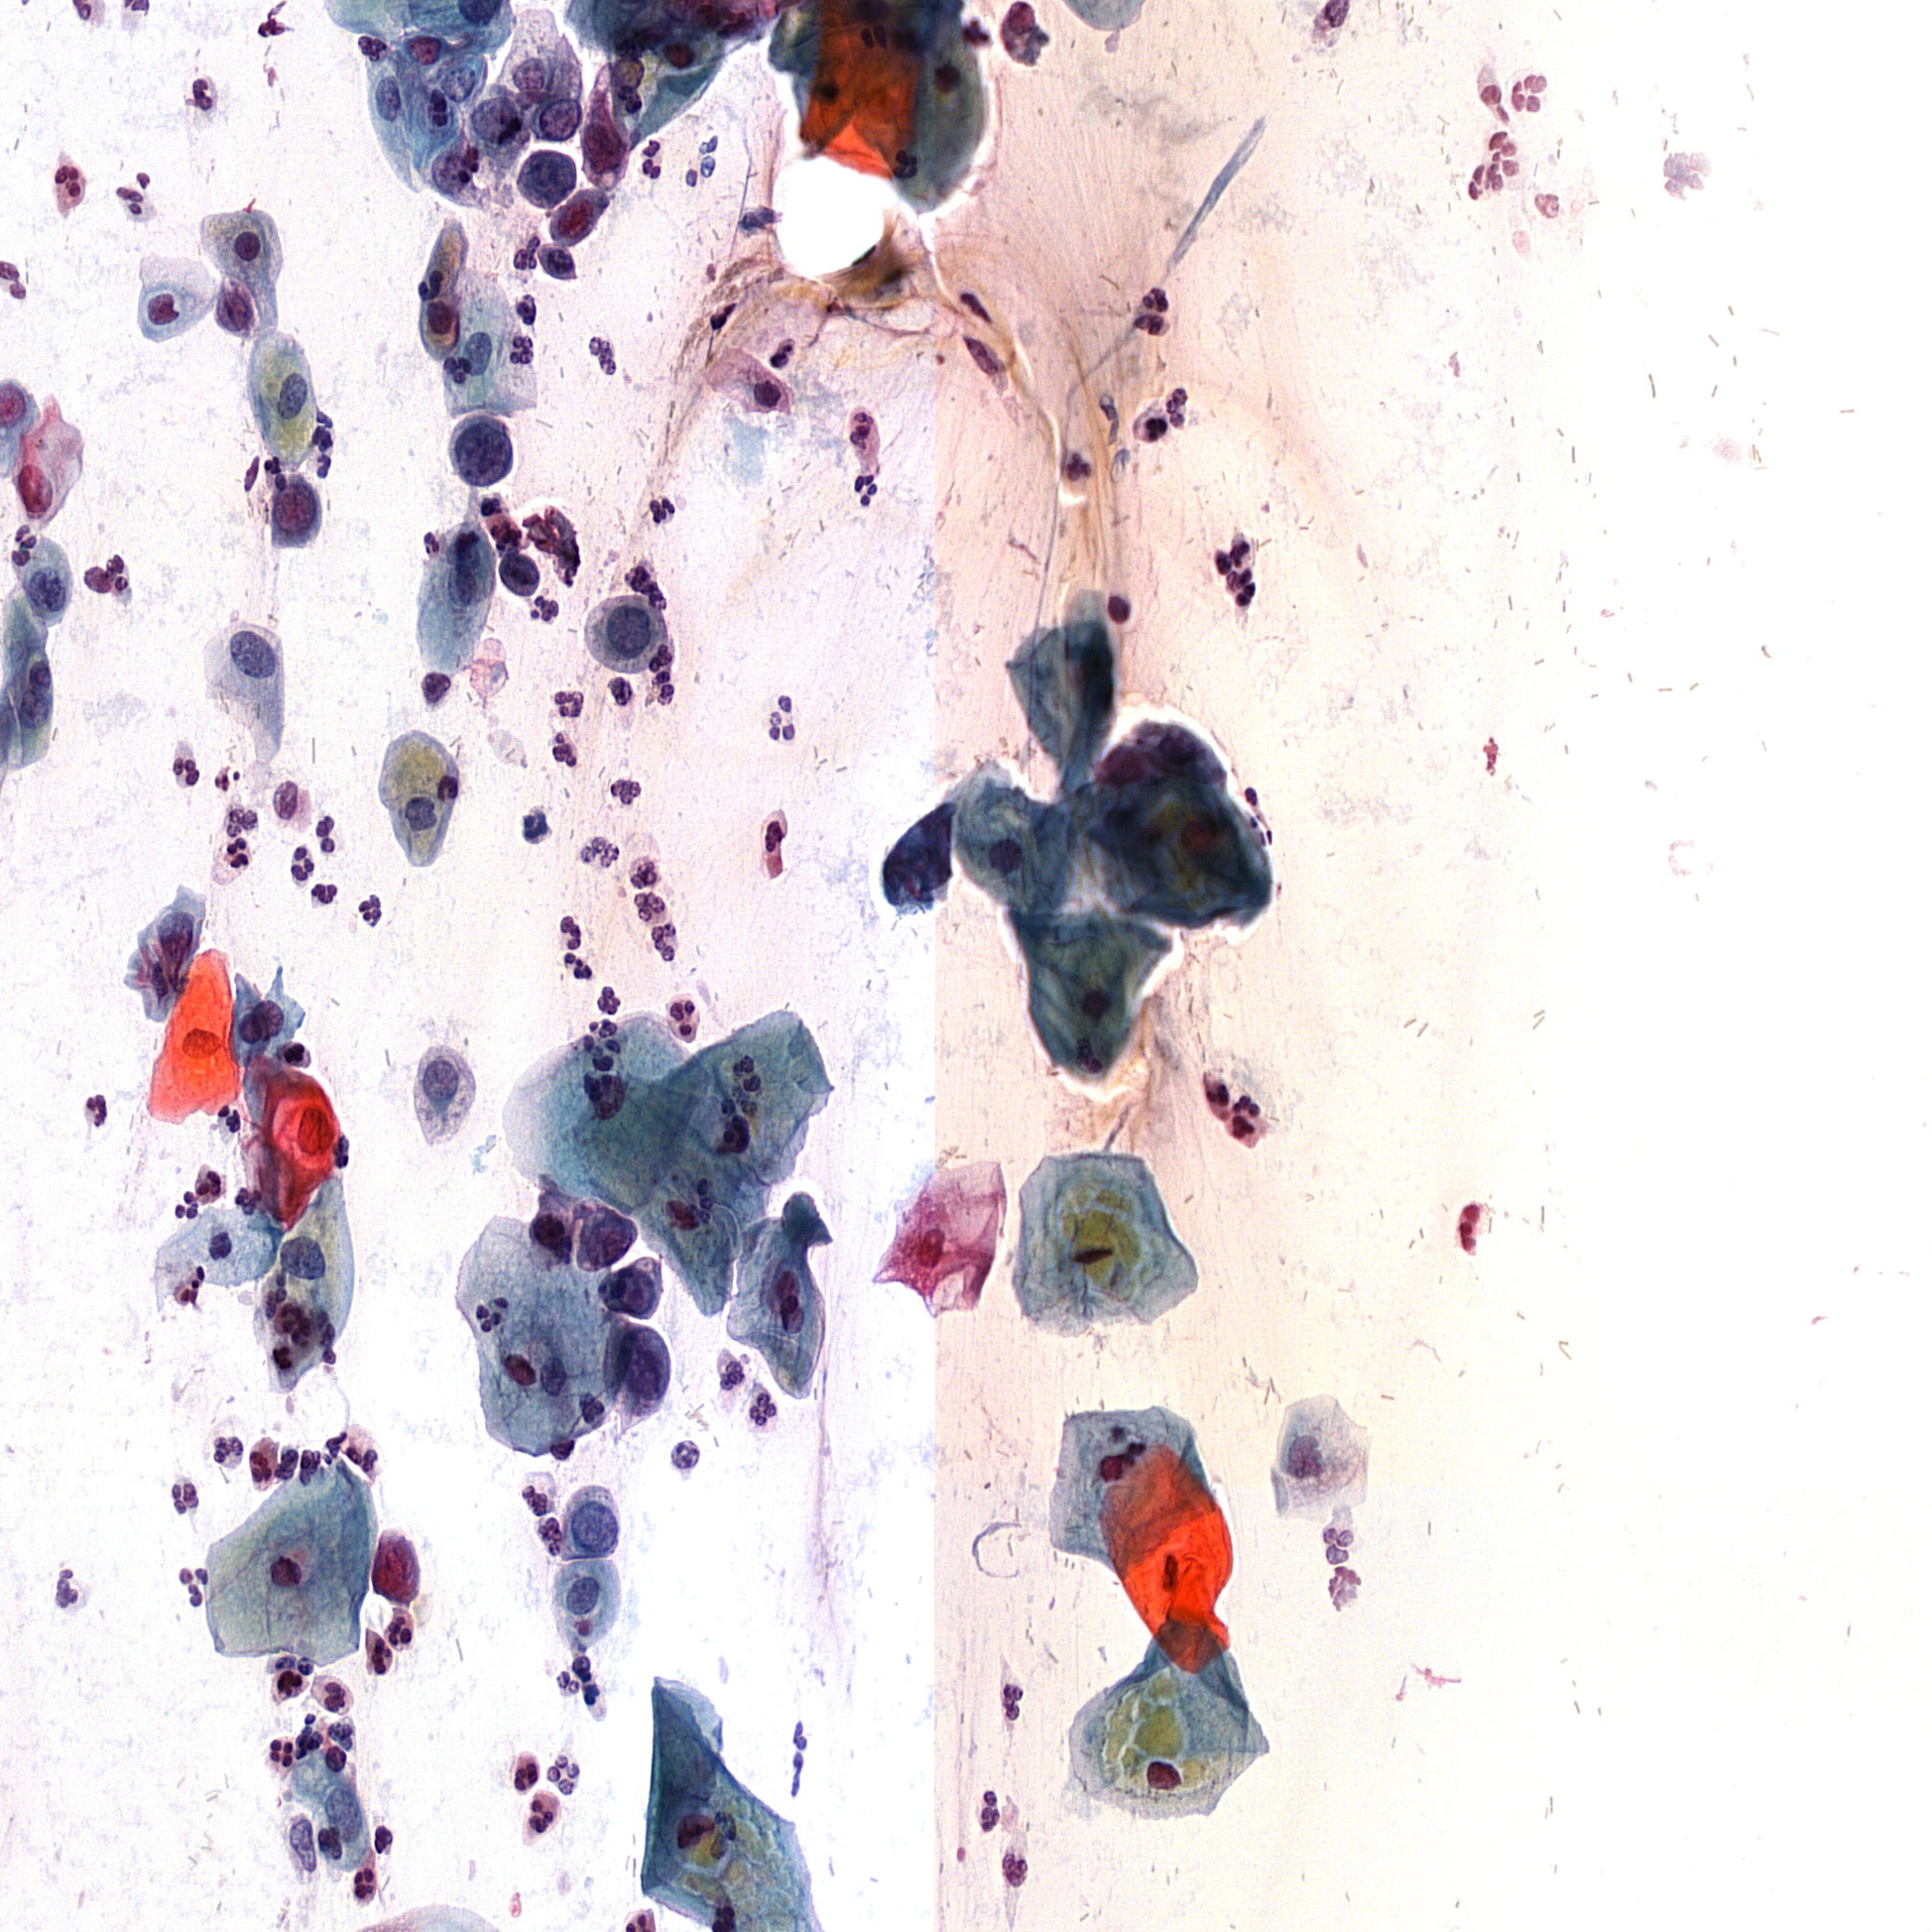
Cervical cytology (conventional smear), Papanicolaou stain.
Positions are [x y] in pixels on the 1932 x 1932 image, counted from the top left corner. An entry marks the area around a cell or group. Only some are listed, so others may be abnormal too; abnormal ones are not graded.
Abnormal epithelial cells at [634 17]
Normal, NILM at [860 108]
Normal, NILM at [470 601]
Normal, NILM at [433 787]
Normal, NILM at [1206 998]
Abnormal epithelial cells at [561 1353]
Normal, NILM at [1213 1765]
Normal, NILM at [729 1859]